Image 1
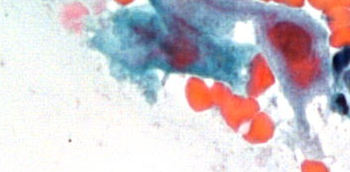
Papanicolaou-stained cervical smear.
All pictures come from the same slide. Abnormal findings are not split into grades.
Seen here: abnormal epithelial cells.
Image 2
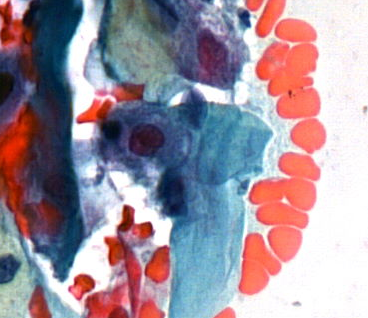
Classified as abnormal epithelial cells.